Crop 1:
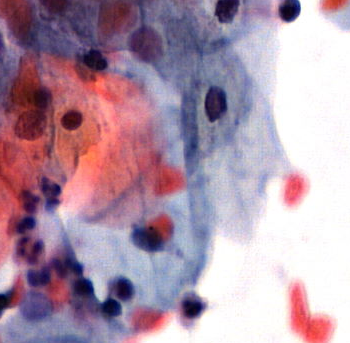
Papanicolaou-stained cervical smear.
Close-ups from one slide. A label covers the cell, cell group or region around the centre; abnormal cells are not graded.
Screening result: normal, NILM
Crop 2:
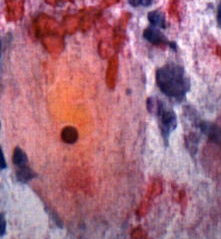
Screening result: normal, NILM
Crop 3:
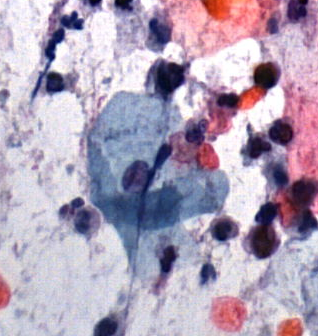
Screening result: normal, NILM
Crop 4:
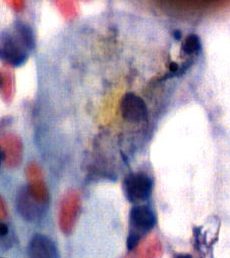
Screening result: normal, NILM
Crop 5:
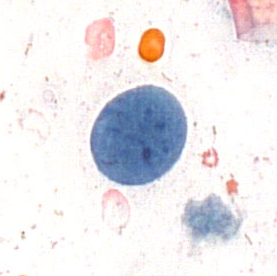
Screening result: unsuitable for assessment